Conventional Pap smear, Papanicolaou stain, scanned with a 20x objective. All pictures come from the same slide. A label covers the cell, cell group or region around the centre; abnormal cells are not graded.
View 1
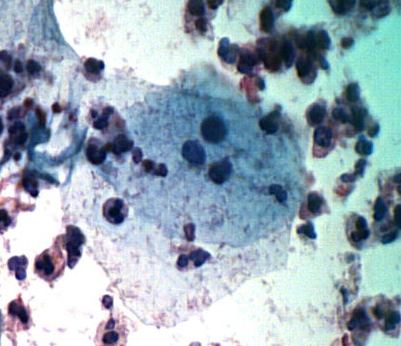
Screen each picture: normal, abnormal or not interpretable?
Seen here: negative for intraepithelial lesion or malignancy (NILM).
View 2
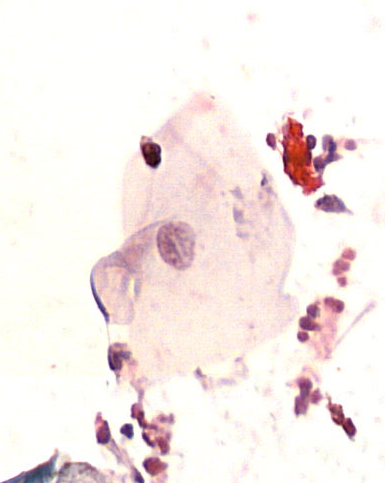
Seen here: negative for intraepithelial lesion or malignancy (NILM).
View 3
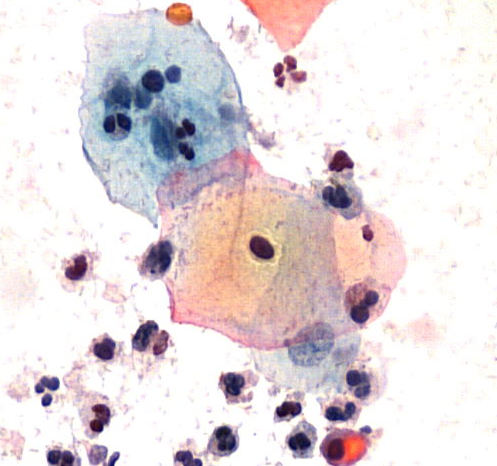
Interpretation: negative for intraepithelial lesion or malignancy (NILM).
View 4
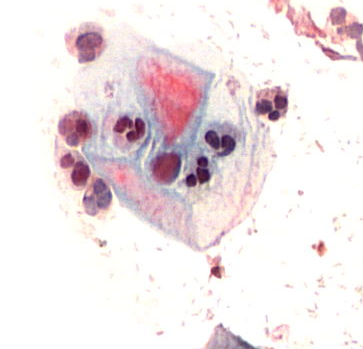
Interpretation: negative for intraepithelial lesion or malignancy (NILM).
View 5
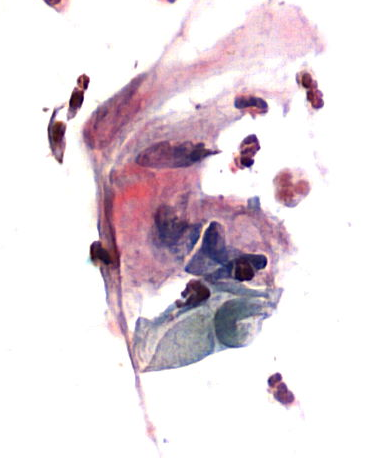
Interpretation: epithelial cell abnormality.
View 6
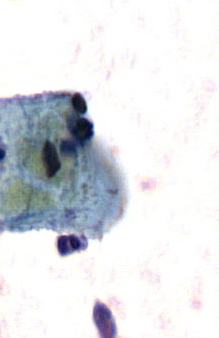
Classified as negative for intraepithelial lesion or malignancy (NILM).
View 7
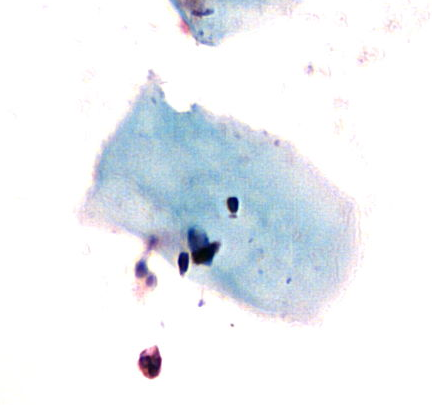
Interpretation: negative for intraepithelial lesion or malignancy (NILM).
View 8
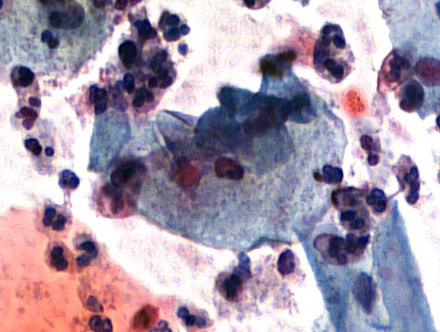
Classified as negative for intraepithelial lesion or malignancy (NILM).